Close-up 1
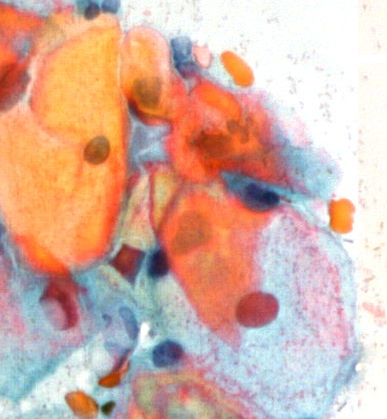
Conventional Pap smear, Papanicolaou stain, scanned with a 20x objective.
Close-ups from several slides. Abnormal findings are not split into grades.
Screening result: normal, NILM
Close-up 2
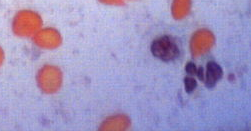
Screening result: unsuitable for assessment